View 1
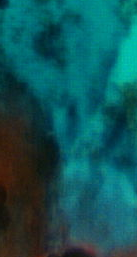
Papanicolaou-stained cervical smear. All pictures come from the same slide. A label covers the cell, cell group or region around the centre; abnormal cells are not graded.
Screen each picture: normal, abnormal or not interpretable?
Interpretation: not suitable for evaluation.
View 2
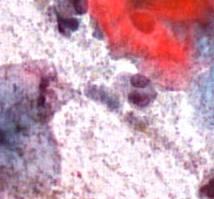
Read as not suitable for evaluation.
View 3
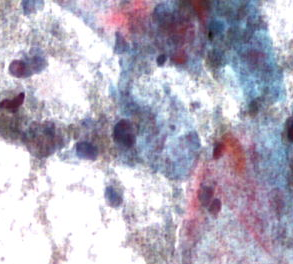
Interpretation: not suitable for evaluation.
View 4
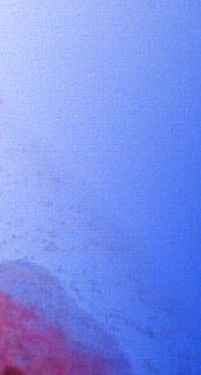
Not suitable for evaluation.